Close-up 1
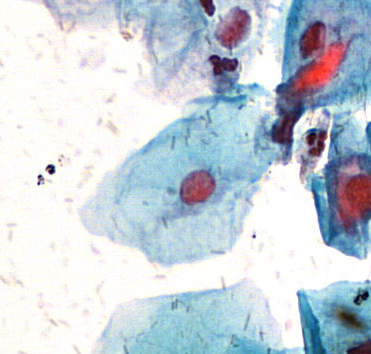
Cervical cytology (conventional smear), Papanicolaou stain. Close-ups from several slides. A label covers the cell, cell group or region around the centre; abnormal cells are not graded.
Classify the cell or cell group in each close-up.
Read as no epithelial abnormality (NILM).
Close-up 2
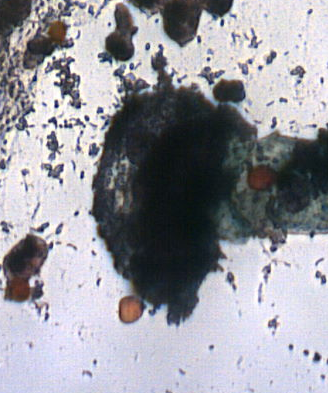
Classified as not suitable for evaluation.
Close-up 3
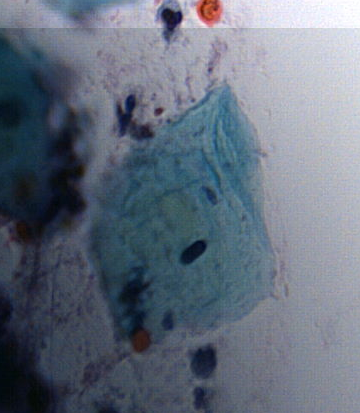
Read as no epithelial abnormality (NILM).
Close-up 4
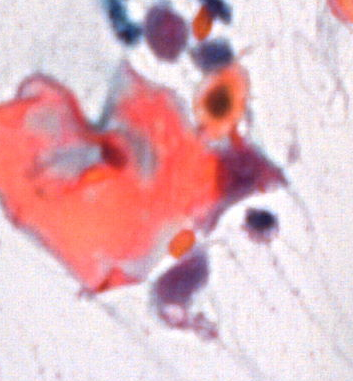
Classified as epithelial cell abnormality.
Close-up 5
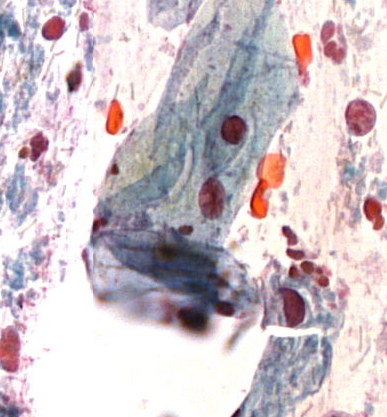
No epithelial abnormality (NILM).
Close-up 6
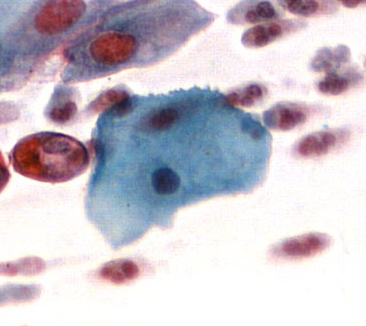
Epithelial cell abnormality.
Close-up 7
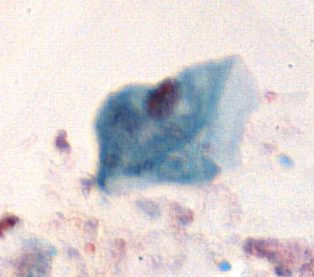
Not suitable for evaluation.
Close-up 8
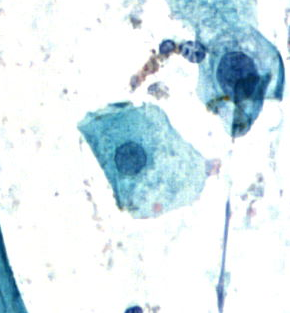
Epithelial cell abnormality.